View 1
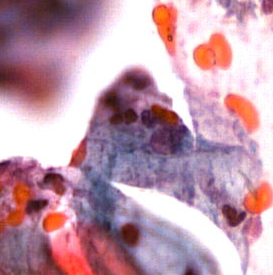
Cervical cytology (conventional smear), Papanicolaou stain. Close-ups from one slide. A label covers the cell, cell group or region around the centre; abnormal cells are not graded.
Classified as unsuitable for assessment.
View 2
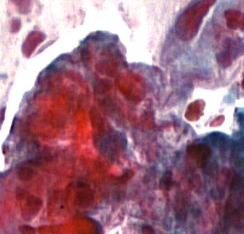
Interpretation: unsuitable for assessment.
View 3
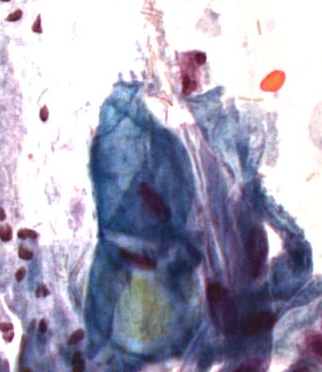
Interpretation: unsuitable for assessment.
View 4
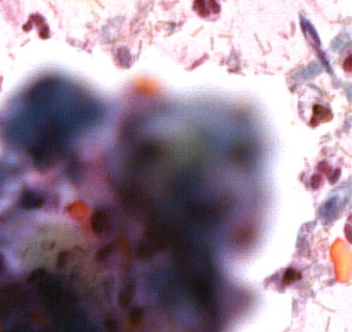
Unsuitable for assessment.
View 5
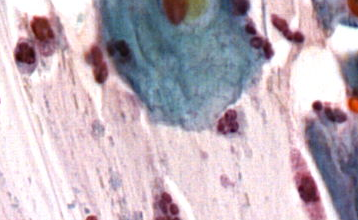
Unsuitable for assessment.
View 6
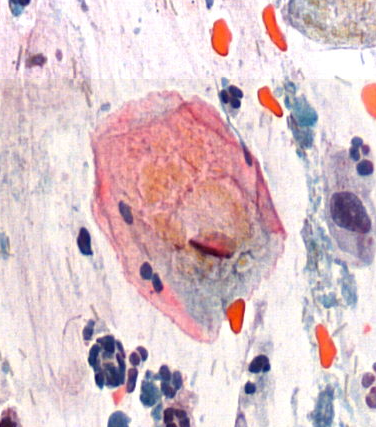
Classified as epithelial cell abnormality.
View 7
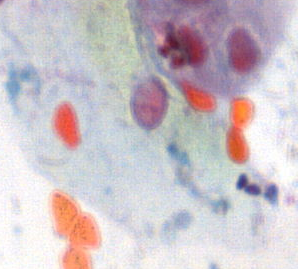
Seen here: unsuitable for assessment.
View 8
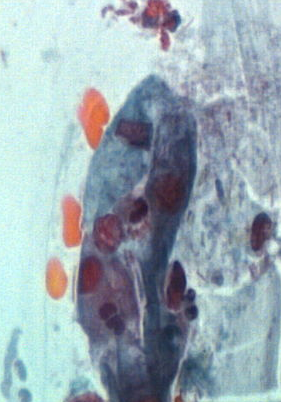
Classified as unsuitable for assessment.